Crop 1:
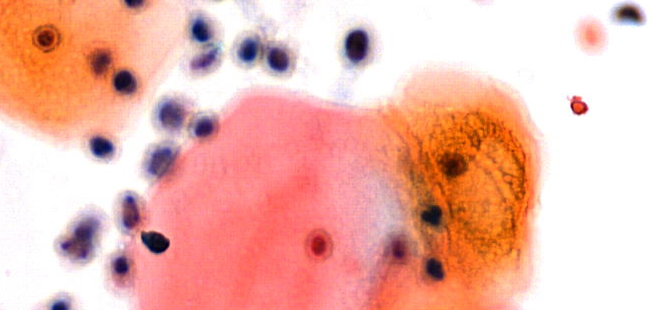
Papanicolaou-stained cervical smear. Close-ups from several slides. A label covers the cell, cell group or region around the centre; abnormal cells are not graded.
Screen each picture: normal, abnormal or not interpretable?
Read as no epithelial abnormality (NILM).
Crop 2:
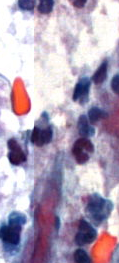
Seen here: not suitable for evaluation.
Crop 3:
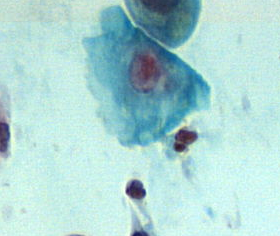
Classified as no epithelial abnormality (NILM).
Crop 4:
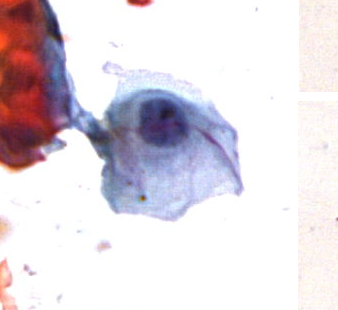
Read as abnormal epithelial cells.